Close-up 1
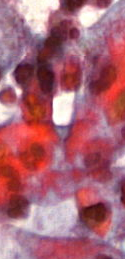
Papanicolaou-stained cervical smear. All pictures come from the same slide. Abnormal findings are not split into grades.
Not suitable for evaluation.
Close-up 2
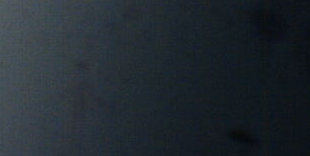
Interpretation: not suitable for evaluation.
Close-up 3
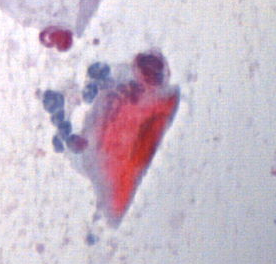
Read as not suitable for evaluation.
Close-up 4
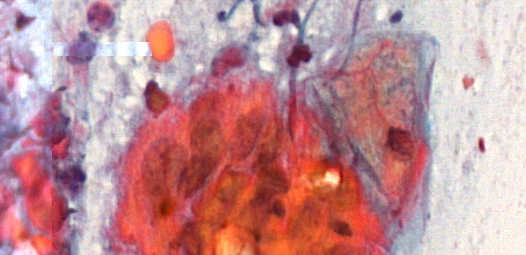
Interpretation: abnormal cells (epithelial cell abnormality).
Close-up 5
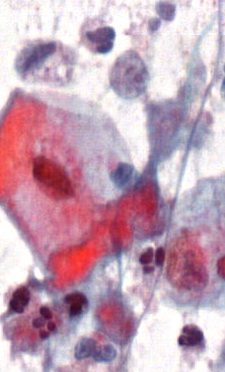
Read as normal, NILM.
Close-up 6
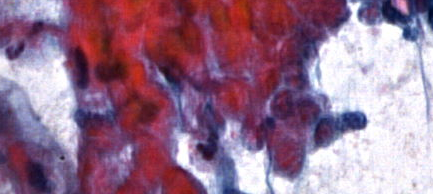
Read as not suitable for evaluation.
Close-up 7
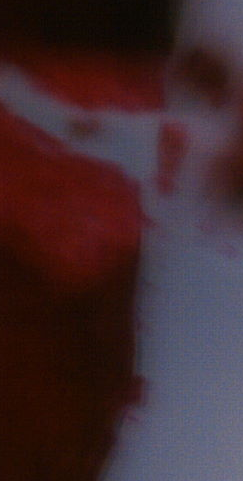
Read as not suitable for evaluation.
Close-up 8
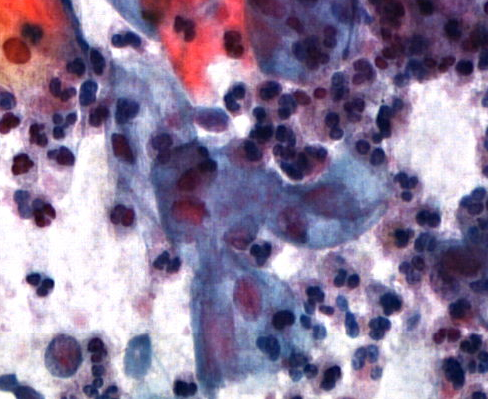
Classified as not suitable for evaluation.